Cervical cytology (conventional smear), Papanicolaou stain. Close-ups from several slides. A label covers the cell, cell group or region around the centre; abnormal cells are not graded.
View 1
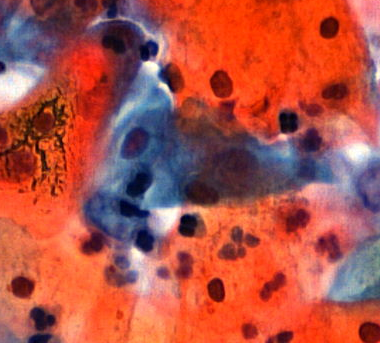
Classified as unsuitable for assessment.
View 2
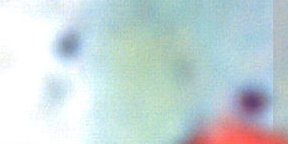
Read as unsuitable for assessment.
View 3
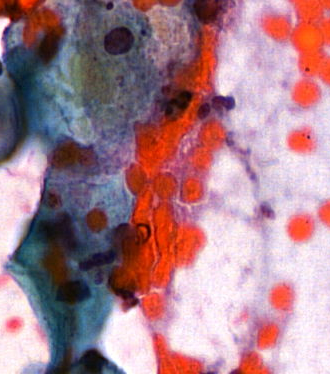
Negative for intraepithelial lesion or malignancy (NILM).